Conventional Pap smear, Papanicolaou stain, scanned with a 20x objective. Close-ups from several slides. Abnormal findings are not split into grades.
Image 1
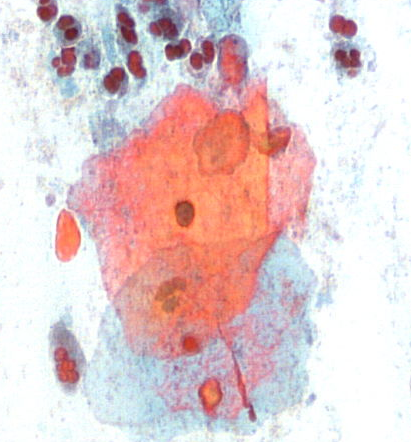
Seen here: normal cells (NILM).
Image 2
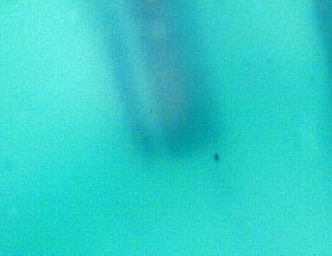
Interpretation: not interpretable.
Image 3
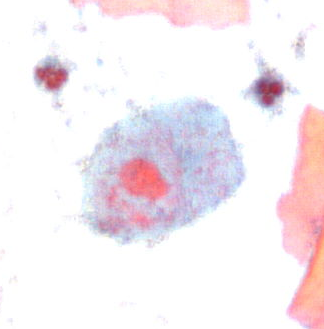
Interpretation: not interpretable.
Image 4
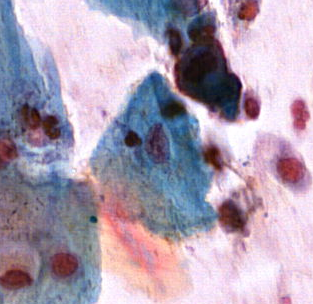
Interpretation: normal cells (NILM).
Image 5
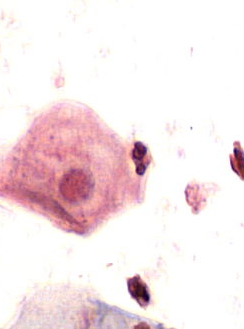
Read as normal cells (NILM).